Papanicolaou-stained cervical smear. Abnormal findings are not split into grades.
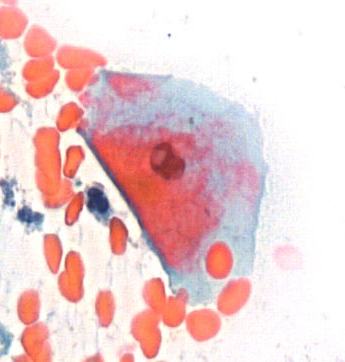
Negative for intraepithelial lesion or malignancy (NILM).